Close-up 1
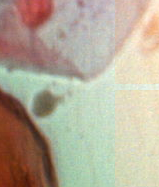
Conventional Pap smear, Papanicolaou stain, scanned with a 20x objective.
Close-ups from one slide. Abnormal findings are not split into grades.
Not suitable for evaluation.
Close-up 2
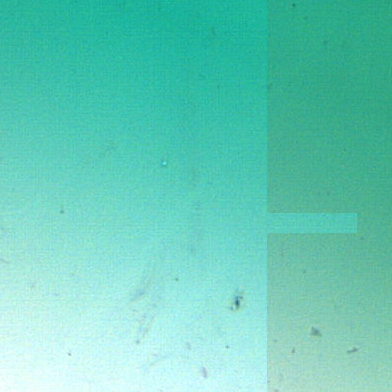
Classified as not suitable for evaluation.
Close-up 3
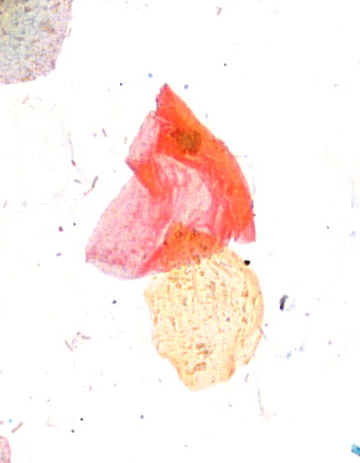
Seen here: not suitable for evaluation.
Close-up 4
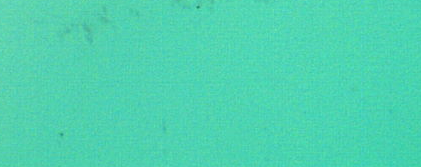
Read as not suitable for evaluation.
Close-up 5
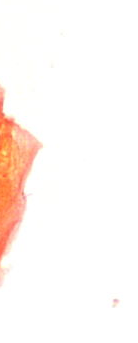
Seen here: not suitable for evaluation.
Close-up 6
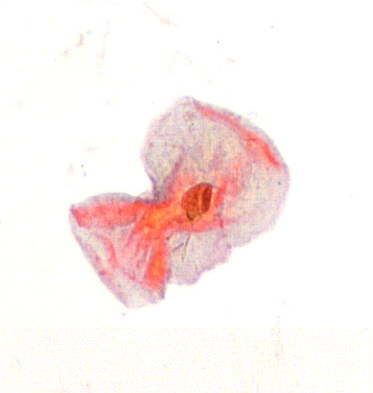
Not suitable for evaluation.
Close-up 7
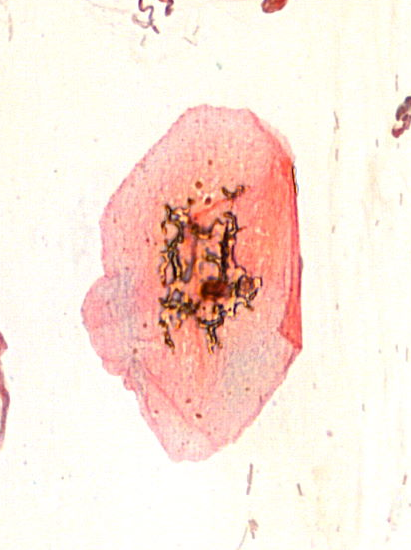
Read as not suitable for evaluation.
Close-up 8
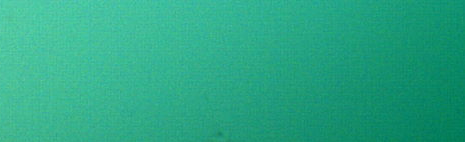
Classified as not suitable for evaluation.